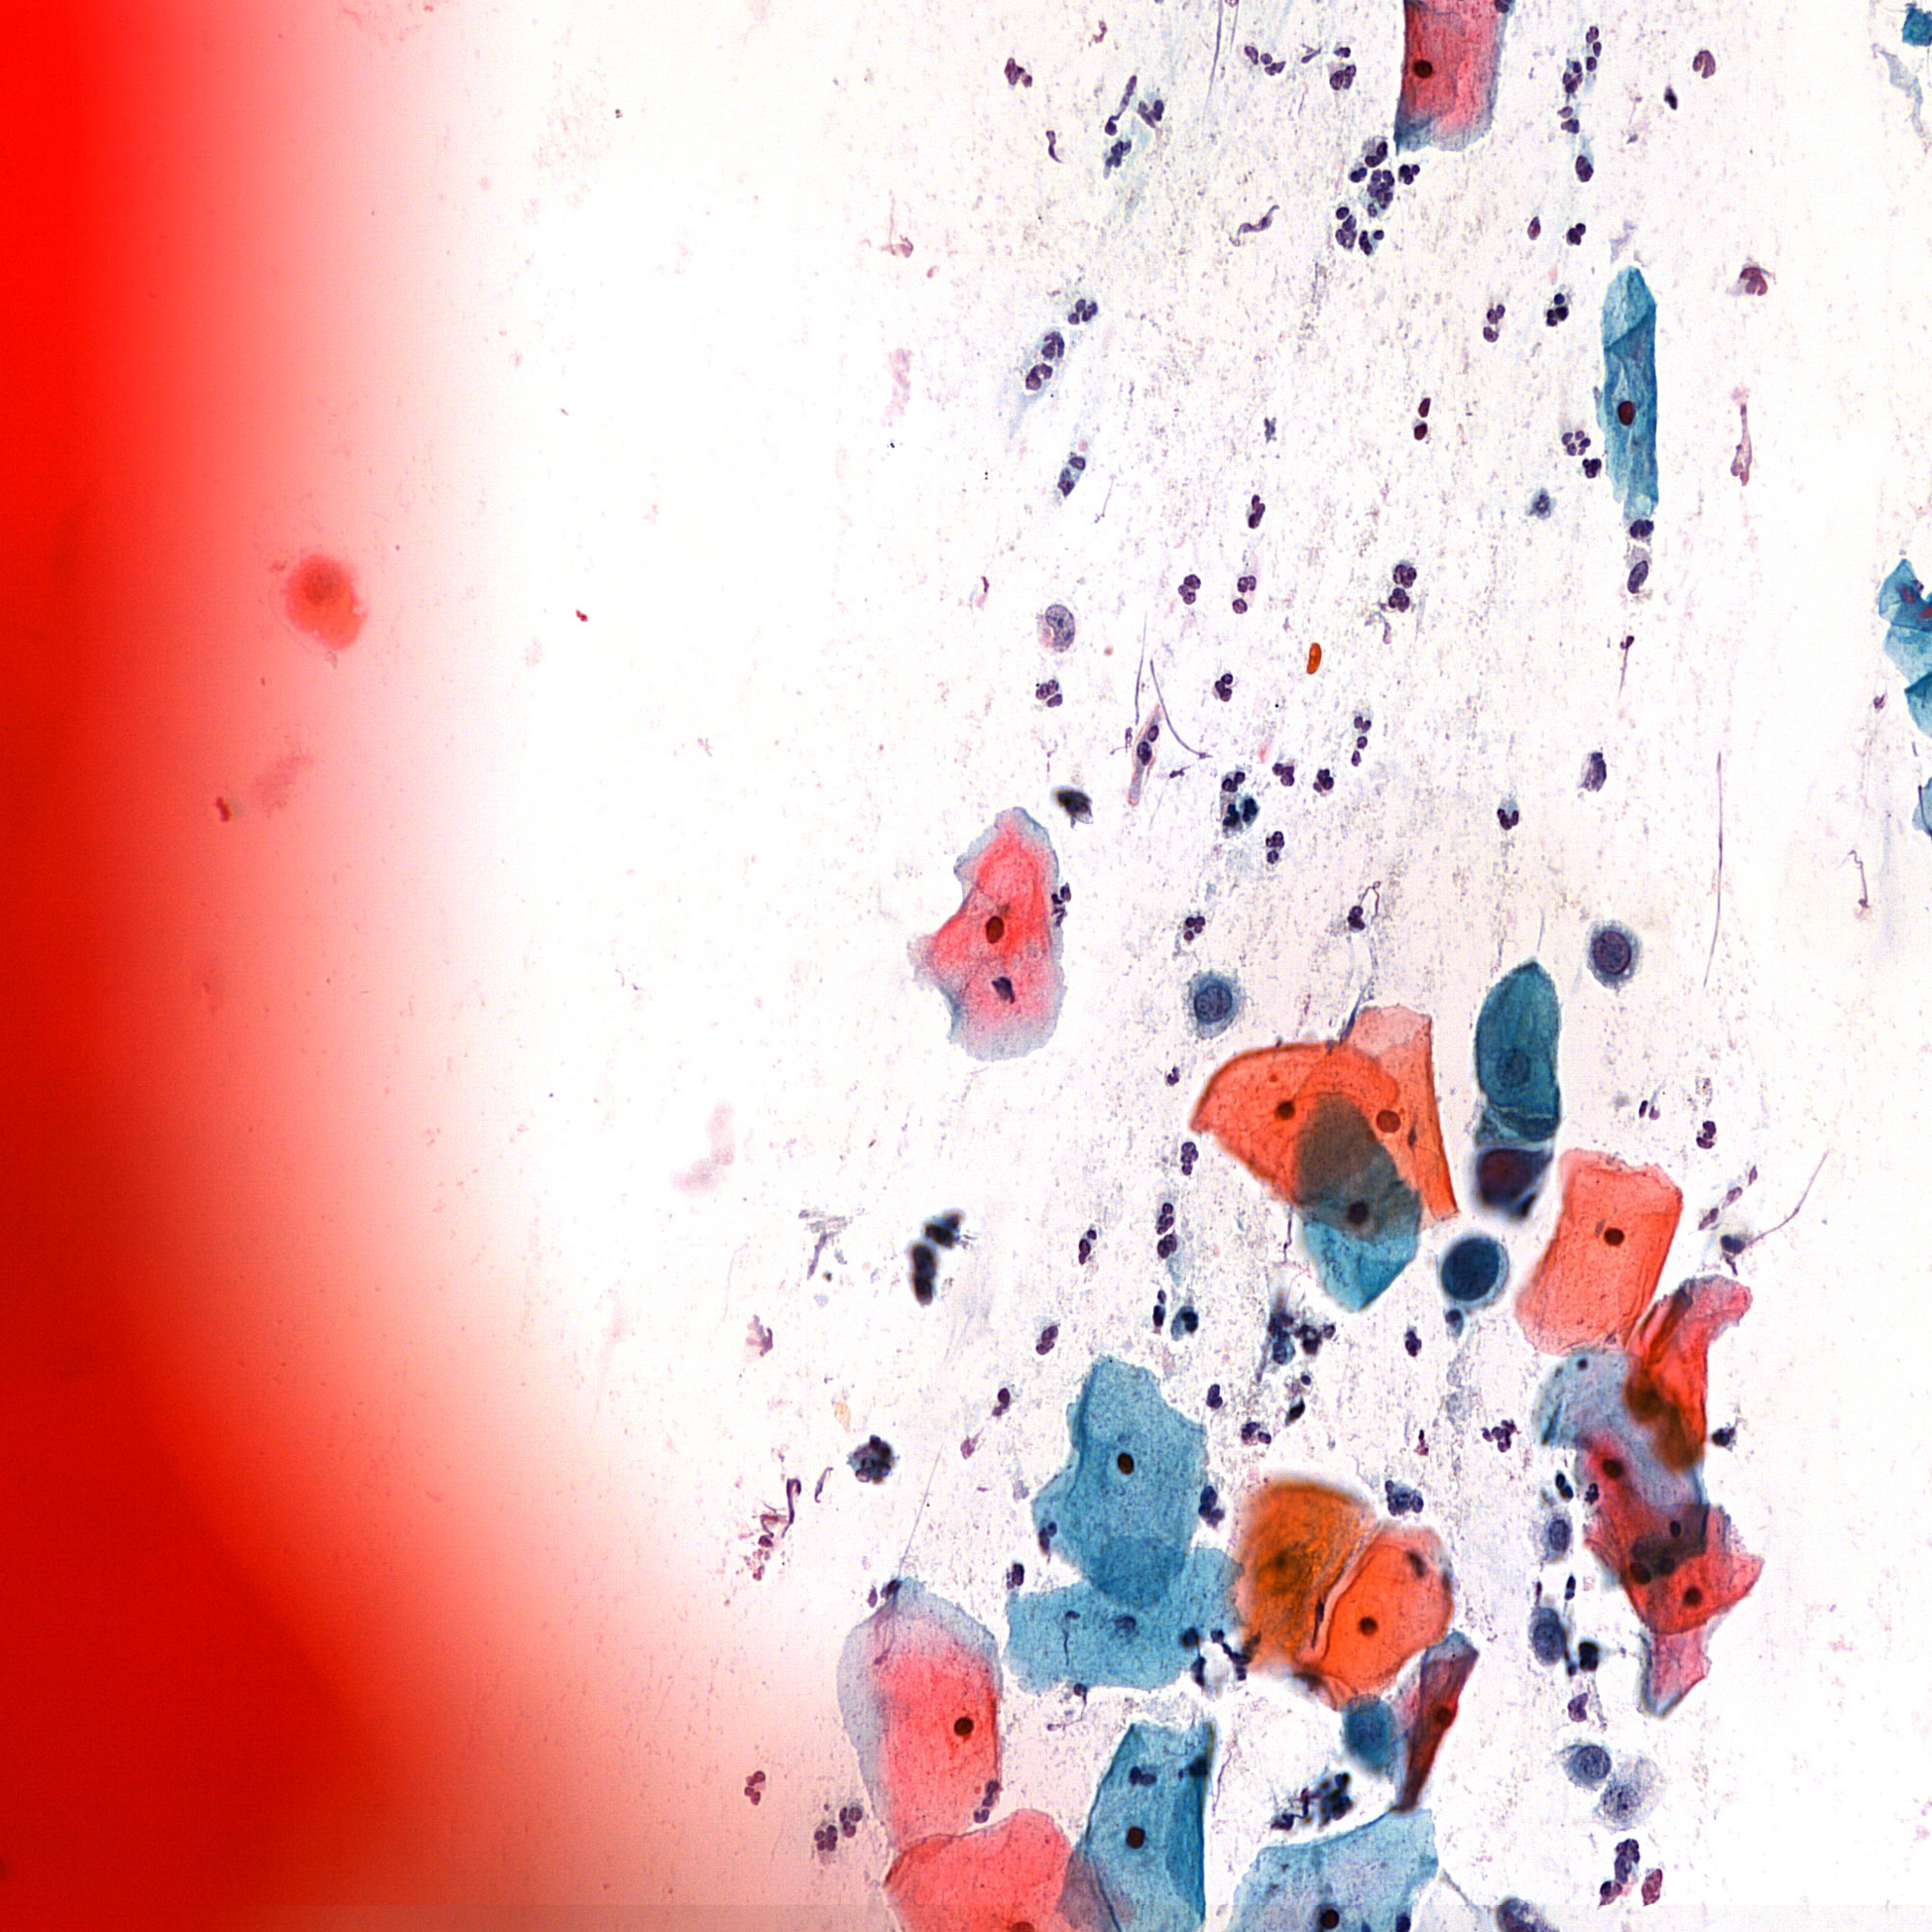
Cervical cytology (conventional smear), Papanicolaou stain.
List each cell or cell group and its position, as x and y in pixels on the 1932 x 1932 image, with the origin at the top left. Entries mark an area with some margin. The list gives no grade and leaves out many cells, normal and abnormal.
1. Normal cells (NILM): x=1457, y=77
2. Normal cells (NILM): x=1638, y=452
3. Normal cells (NILM): x=1002, y=934
4. Normal cells (NILM): x=1512, y=1060
5. Normal cells (NILM): x=1675, y=1596
6. Normal cells (NILM): x=1056, y=1802